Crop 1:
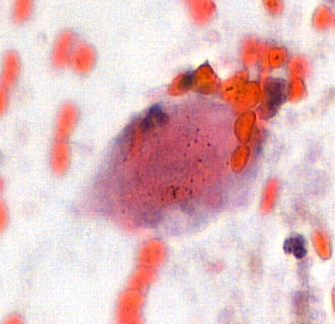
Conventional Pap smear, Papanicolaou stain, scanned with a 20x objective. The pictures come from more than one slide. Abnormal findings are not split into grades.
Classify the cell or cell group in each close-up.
Seen here: unsuitable for assessment.
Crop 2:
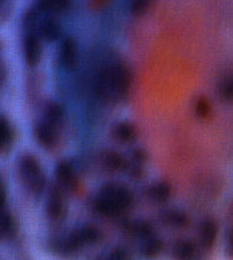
Interpretation: unsuitable for assessment.